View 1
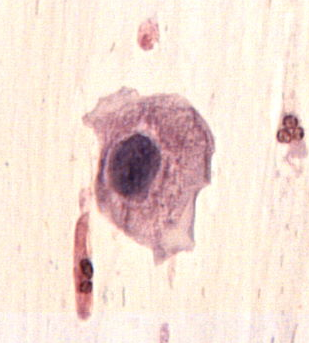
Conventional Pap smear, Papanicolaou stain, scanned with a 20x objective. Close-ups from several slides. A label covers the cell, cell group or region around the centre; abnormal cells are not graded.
Screening result: epithelial cell abnormality
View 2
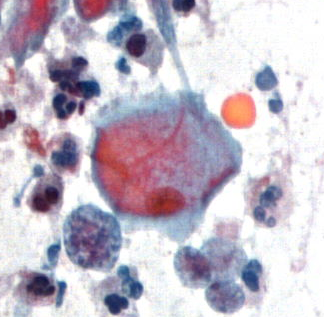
Screening result: unsuitable for assessment
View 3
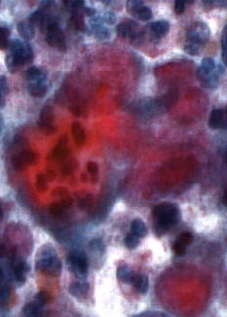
Screening result: epithelial cell abnormality